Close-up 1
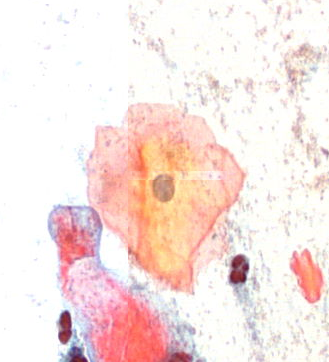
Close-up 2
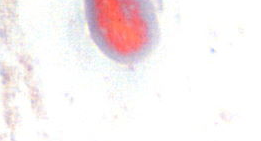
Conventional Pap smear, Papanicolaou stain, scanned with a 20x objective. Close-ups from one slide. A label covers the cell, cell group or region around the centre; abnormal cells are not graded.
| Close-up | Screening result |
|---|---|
| 1 | negative for intraepithelial lesion or malignancy (NILM) |
| 2 | unsuitable for assessment |